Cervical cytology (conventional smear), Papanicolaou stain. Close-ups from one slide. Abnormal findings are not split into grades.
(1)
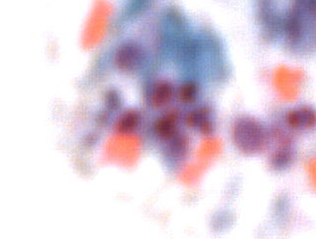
Not interpretable.
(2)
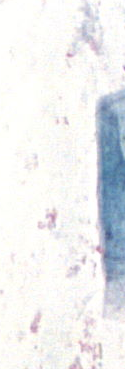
Interpretation: not interpretable.
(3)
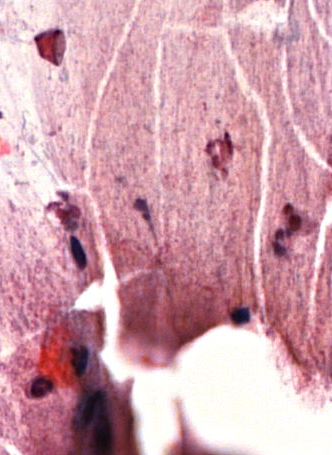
Classified as not interpretable.